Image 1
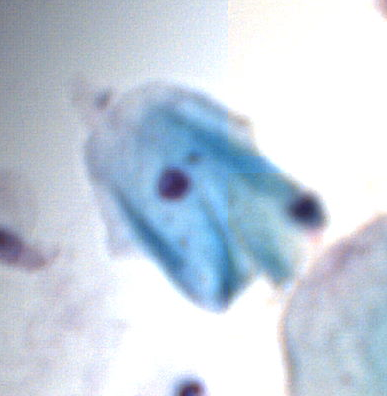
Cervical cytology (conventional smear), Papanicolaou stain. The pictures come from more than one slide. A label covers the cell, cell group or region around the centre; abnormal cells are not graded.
Negative for intraepithelial lesion or malignancy (NILM).
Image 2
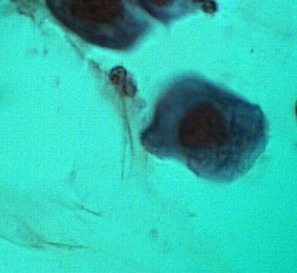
Read as epithelial cell abnormality.
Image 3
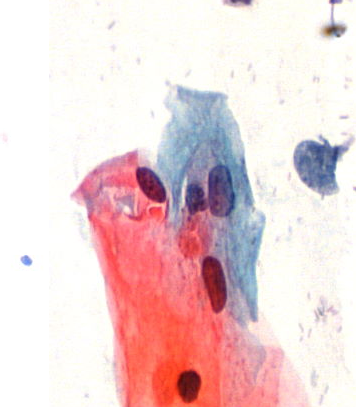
Epithelial cell abnormality.